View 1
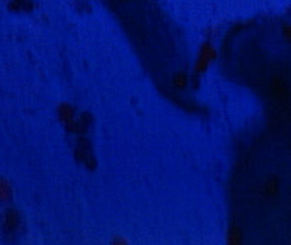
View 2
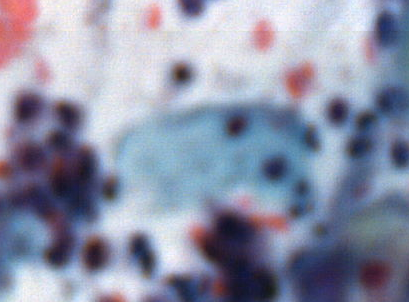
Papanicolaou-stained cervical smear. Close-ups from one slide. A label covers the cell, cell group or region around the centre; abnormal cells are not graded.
View 1: not interpretable
View 2: not interpretable